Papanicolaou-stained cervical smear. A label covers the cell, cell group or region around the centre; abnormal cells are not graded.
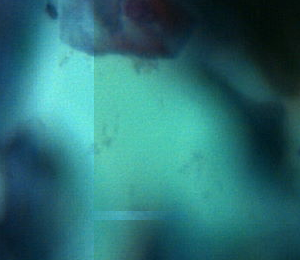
Not interpretable.